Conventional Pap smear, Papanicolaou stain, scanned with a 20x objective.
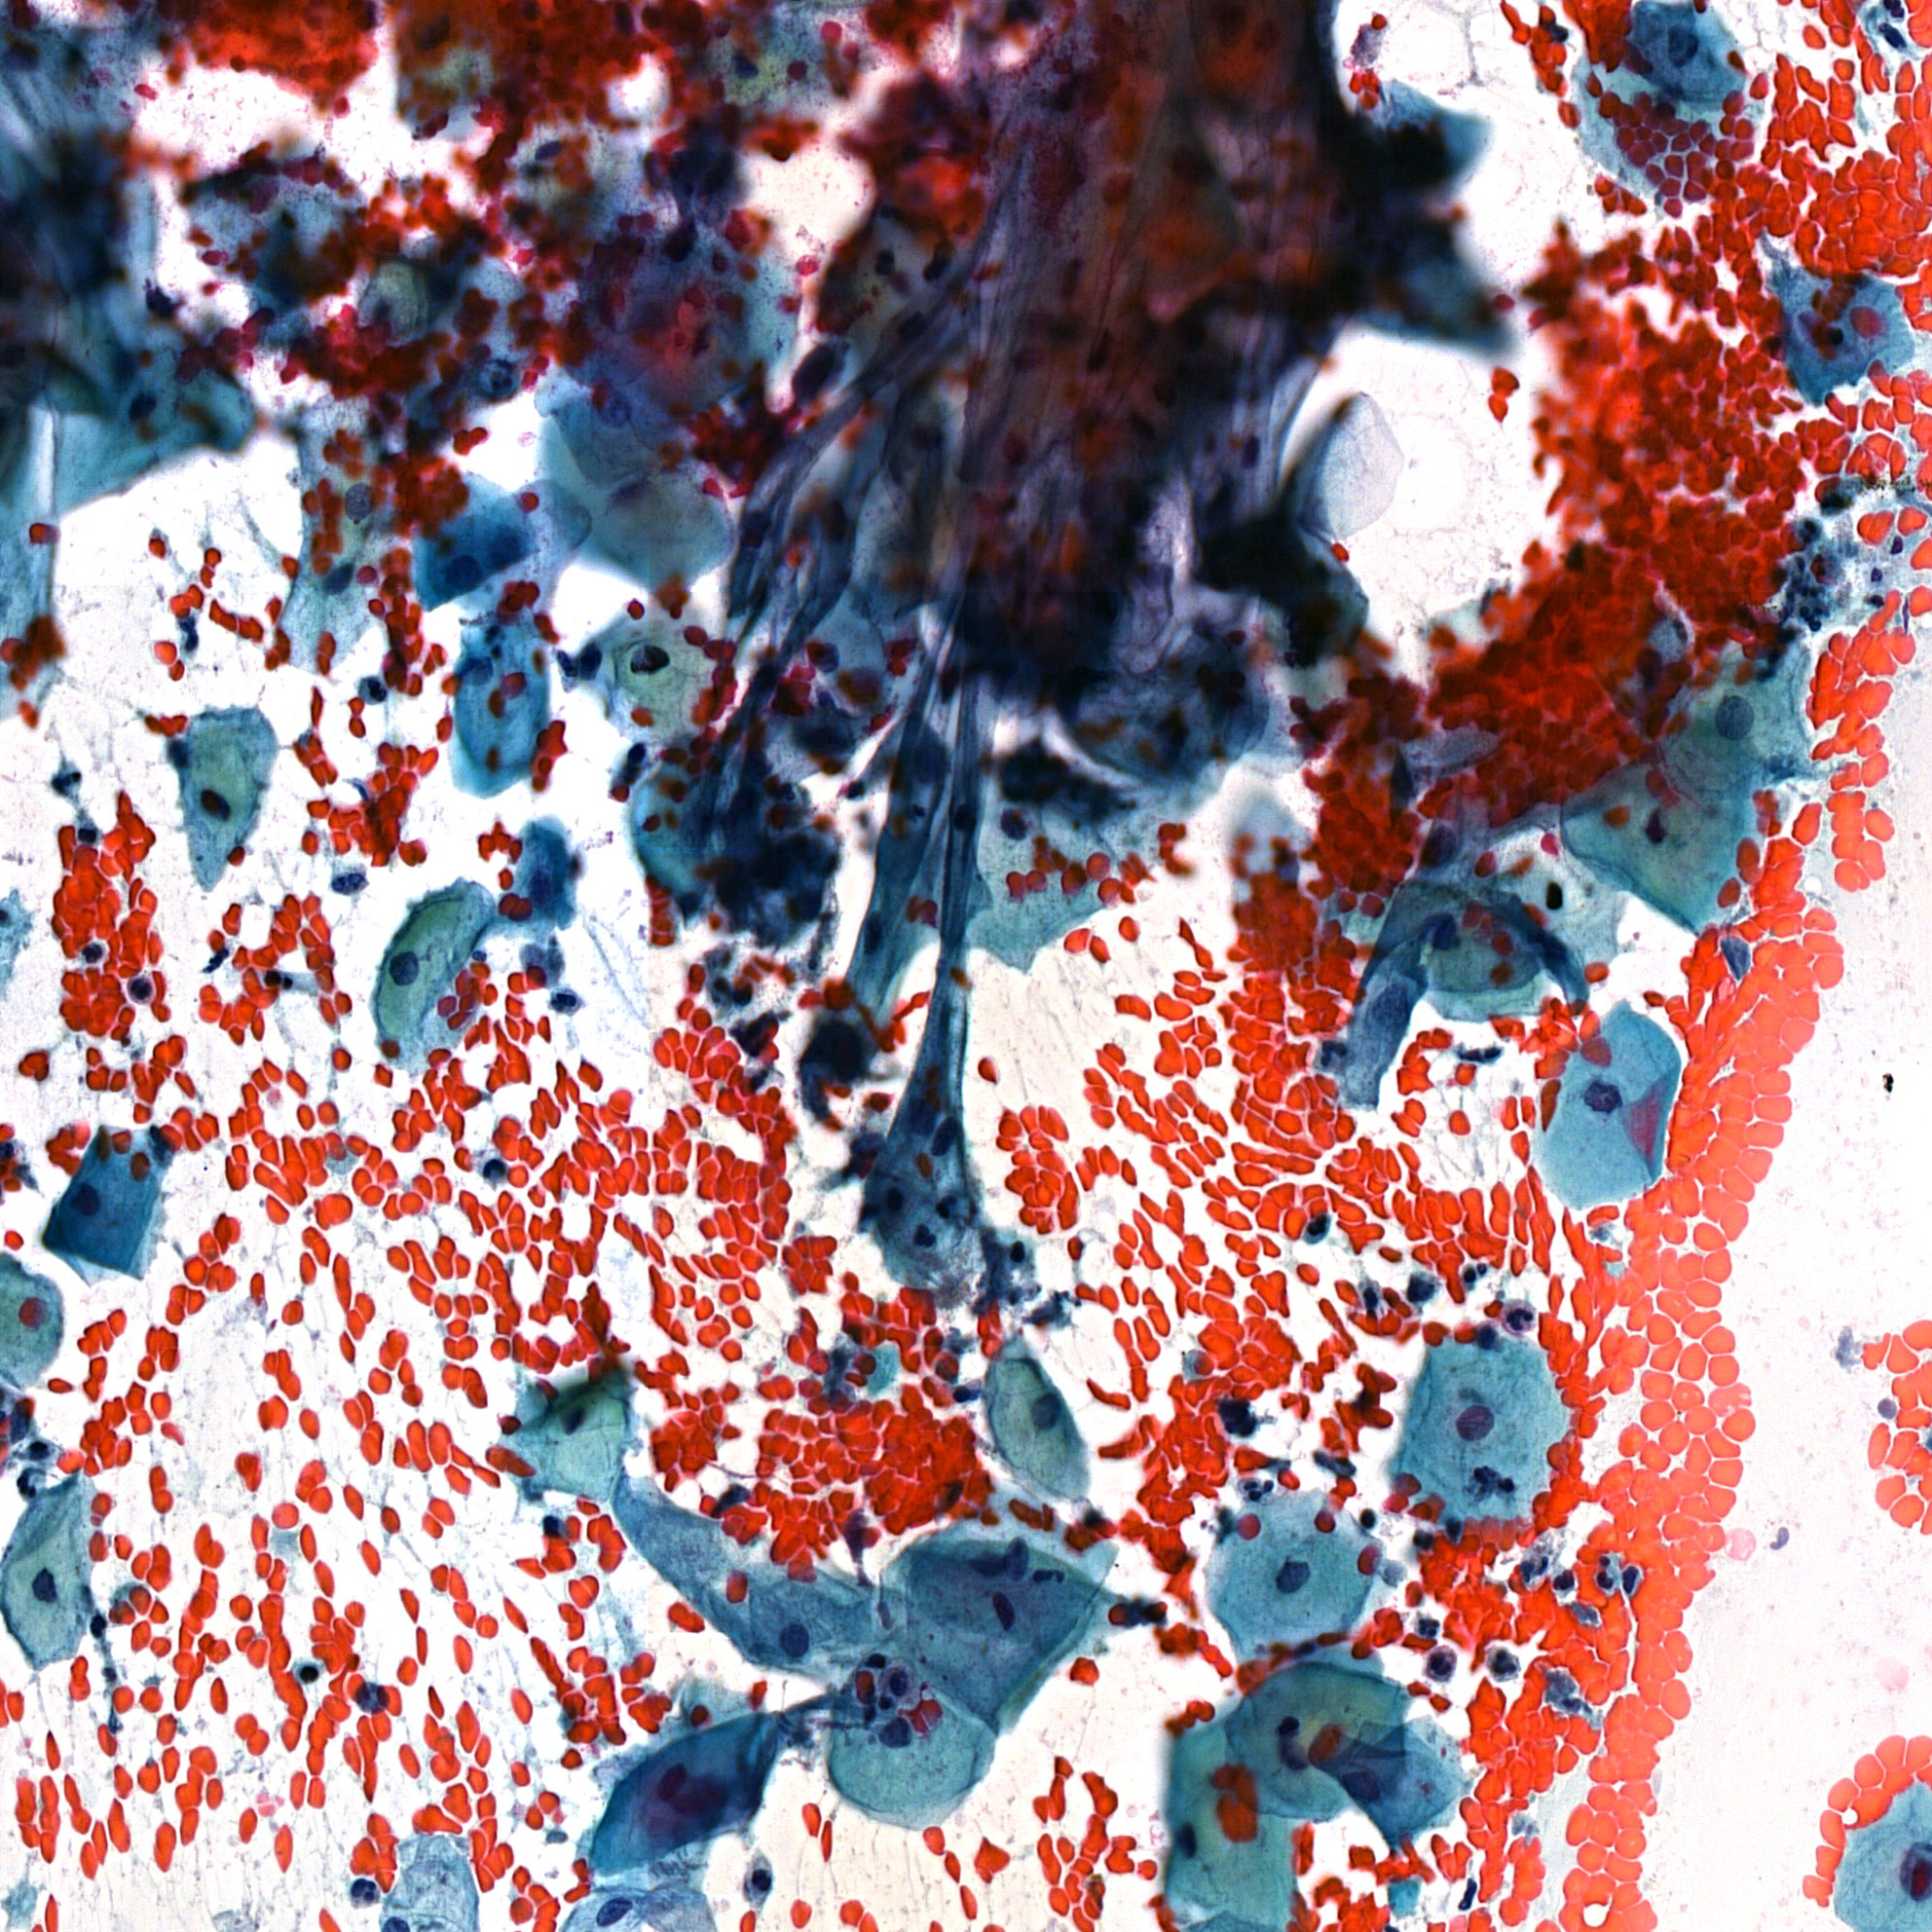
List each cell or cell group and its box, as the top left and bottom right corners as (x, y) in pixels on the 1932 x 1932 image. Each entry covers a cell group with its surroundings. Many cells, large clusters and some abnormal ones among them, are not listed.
Epithelial cell abnormality at (489, 538), (783, 817)
Normal cells (NILM) at (0, 1175), (154, 1538)
Normal cells (NILM) at (1313, 1255), (1634, 1585)